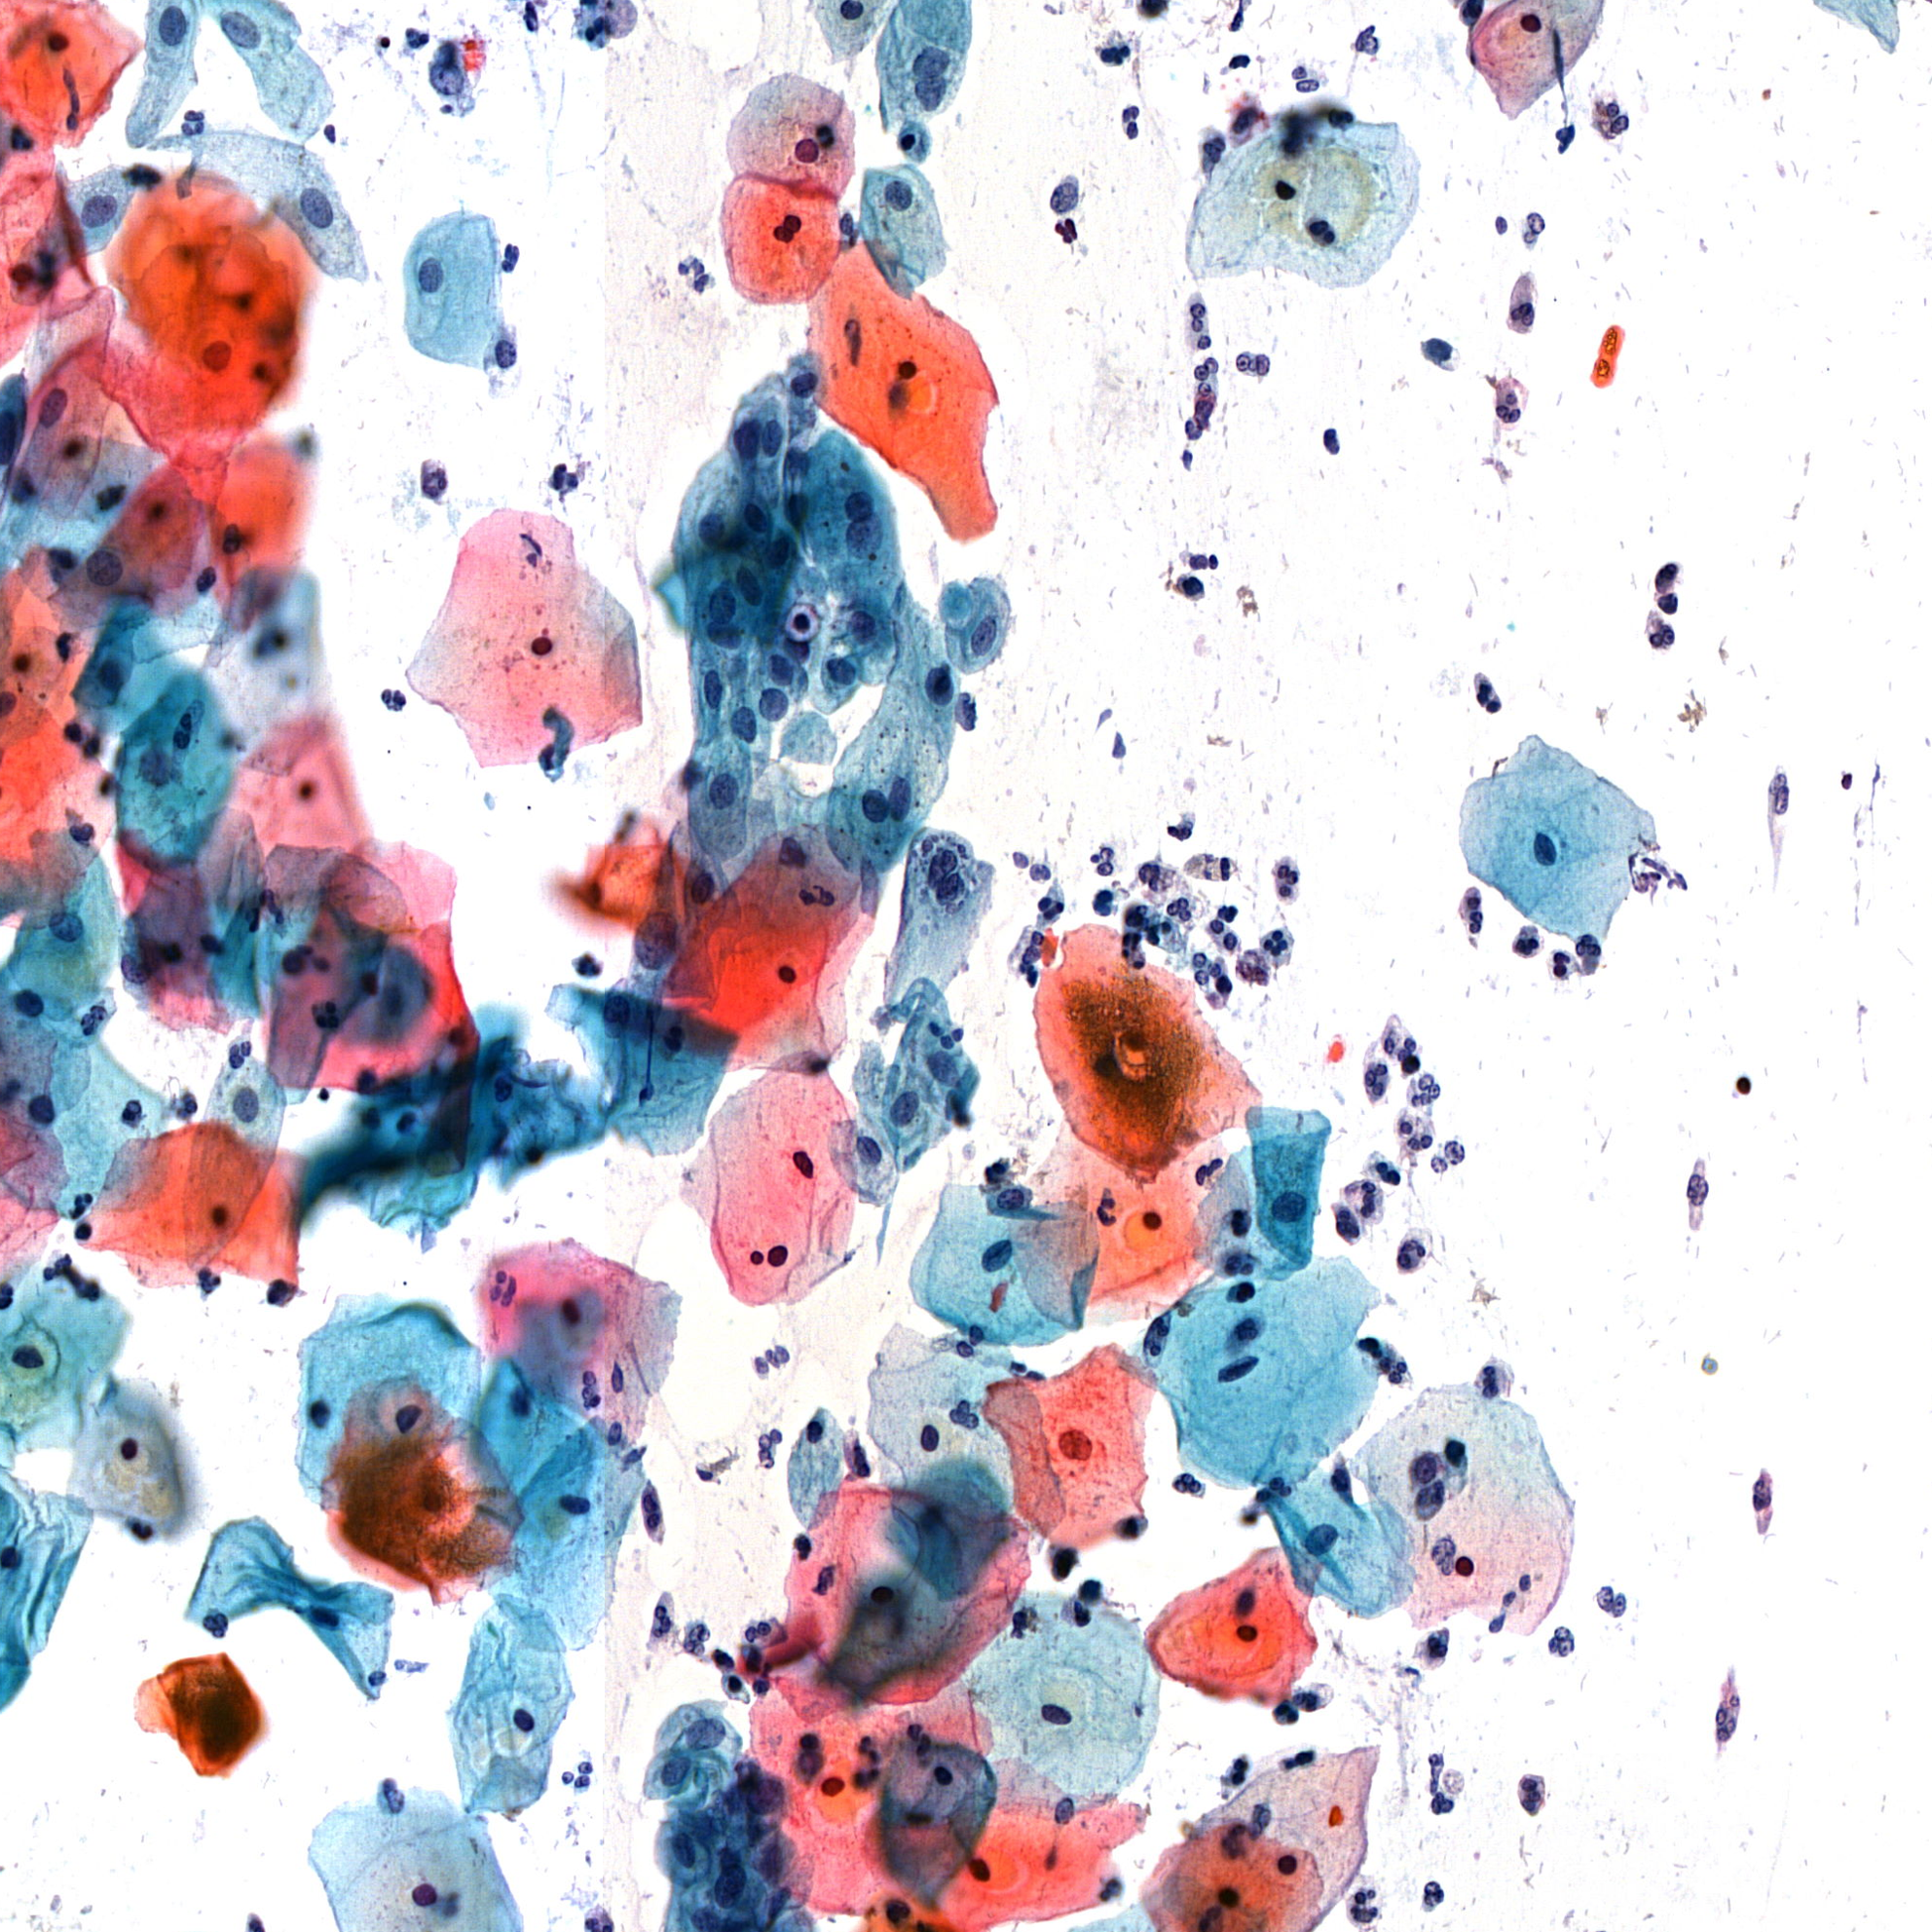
Papanicolaou-stained cervical smear.
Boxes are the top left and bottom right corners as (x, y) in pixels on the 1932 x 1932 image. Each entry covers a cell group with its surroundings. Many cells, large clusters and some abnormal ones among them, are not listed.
Abnormal epithelial cells: (562, 1617), (887, 1932)
No epithelial abnormality (NILM): (765, 0), (1062, 209); (331, 420), (733, 856); (1368, 652), (1743, 1033)